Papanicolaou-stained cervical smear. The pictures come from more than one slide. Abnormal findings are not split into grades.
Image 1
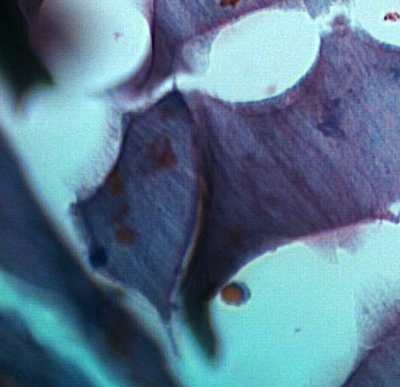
Screening result: not interpretable
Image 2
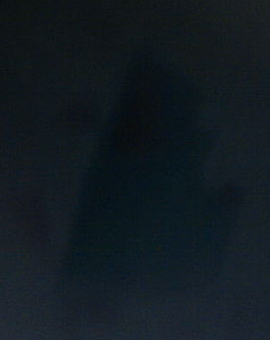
Screening result: not interpretable
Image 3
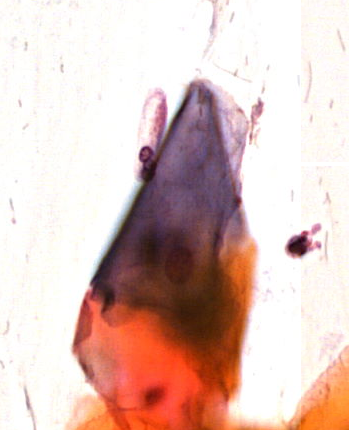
Screening result: not interpretable
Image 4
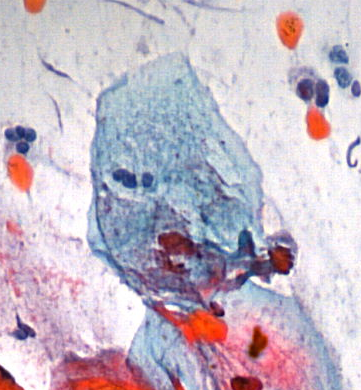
Screening result: normal cells (NILM)
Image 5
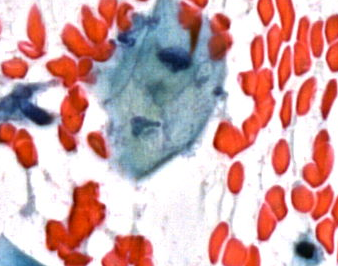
Screening result: normal cells (NILM)